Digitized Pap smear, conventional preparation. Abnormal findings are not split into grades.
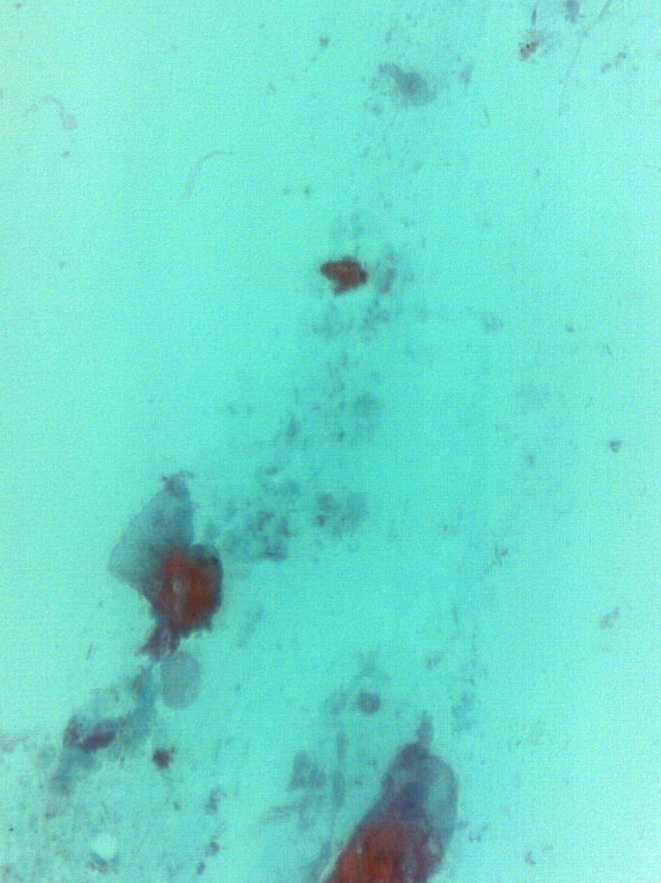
Screening result: unsuitable for assessment